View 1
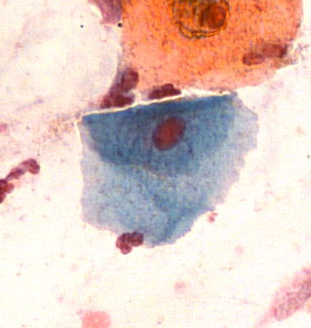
Papanicolaou-stained cervical smear.
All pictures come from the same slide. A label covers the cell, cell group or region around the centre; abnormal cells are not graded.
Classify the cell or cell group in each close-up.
Classified as no epithelial abnormality (NILM).
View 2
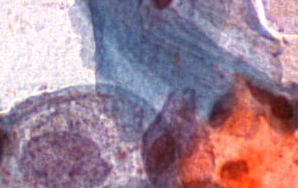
Interpretation: abnormal cells (epithelial cell abnormality).
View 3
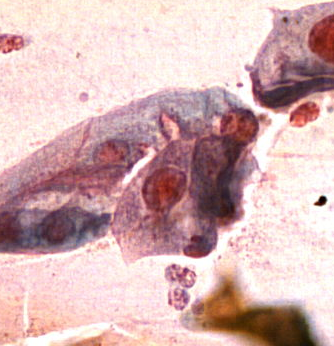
Abnormal cells (epithelial cell abnormality).